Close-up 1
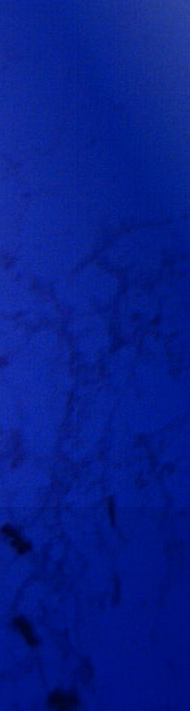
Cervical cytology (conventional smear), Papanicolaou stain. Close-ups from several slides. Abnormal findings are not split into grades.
{"screening_result": "not interpretable"}
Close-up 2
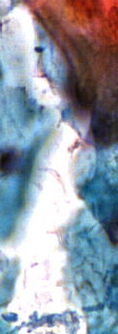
{"screening_result": "not interpretable"}
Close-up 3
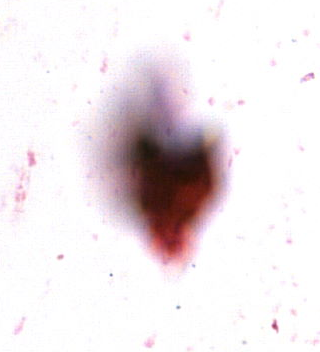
{"screening_result": "not interpretable"}
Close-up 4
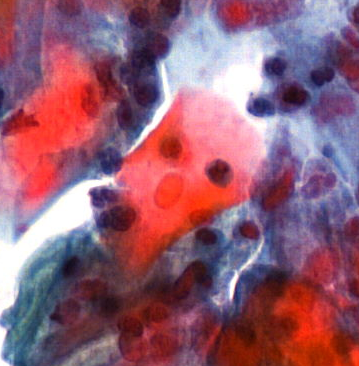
{"screening_result": "normal cells (NILM)"}
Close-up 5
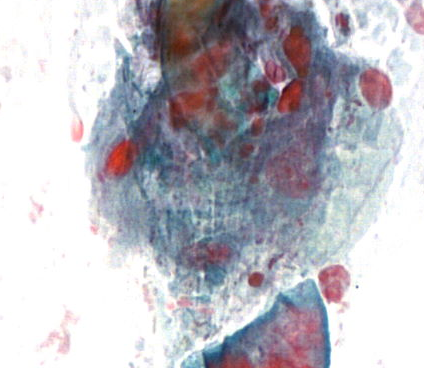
{"screening_result": "abnormal cells (epithelial cell abnormality)"}
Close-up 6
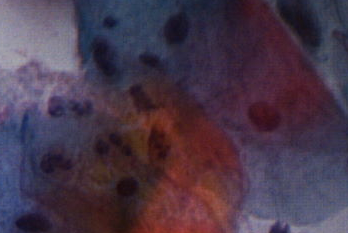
{"screening_result": "not interpretable"}